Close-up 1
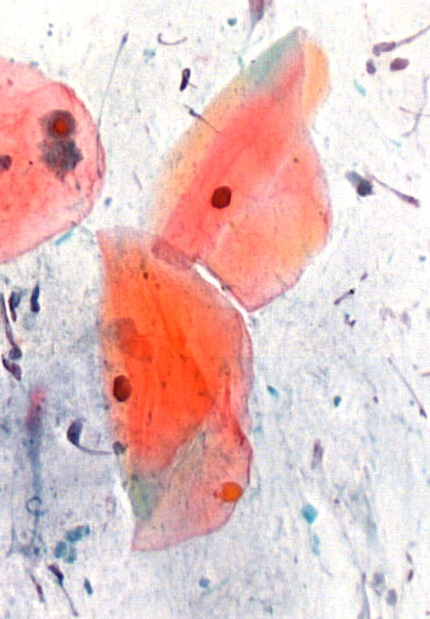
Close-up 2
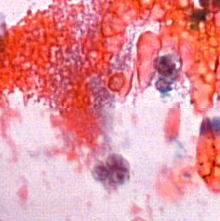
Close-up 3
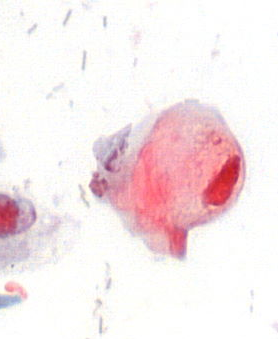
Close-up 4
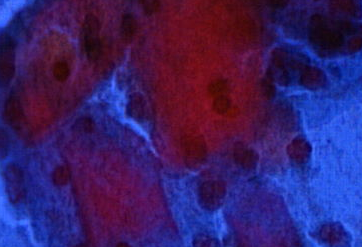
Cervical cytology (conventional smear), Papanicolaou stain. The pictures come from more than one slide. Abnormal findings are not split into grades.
Close-up 1: negative for intraepithelial lesion or malignancy (NILM)
Close-up 2: unsuitable for assessment
Close-up 3: unsuitable for assessment
Close-up 4: negative for intraepithelial lesion or malignancy (NILM)